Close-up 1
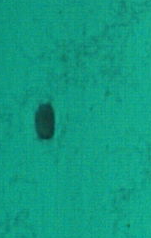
Digitized Pap smear, conventional preparation.
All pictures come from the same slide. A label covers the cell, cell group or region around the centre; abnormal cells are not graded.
Read as not interpretable.
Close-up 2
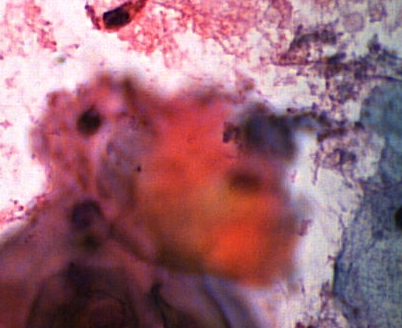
Seen here: not interpretable.
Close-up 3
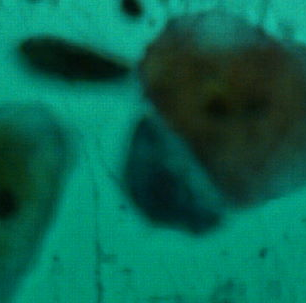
Classified as not interpretable.
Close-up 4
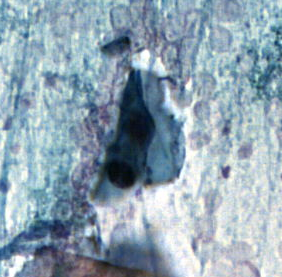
Read as not interpretable.
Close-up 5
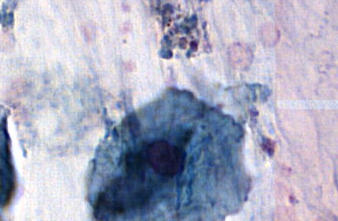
Seen here: not interpretable.
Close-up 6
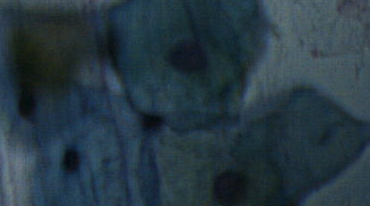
Classified as not interpretable.
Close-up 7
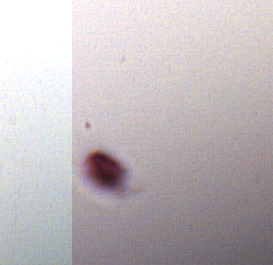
Seen here: not interpretable.
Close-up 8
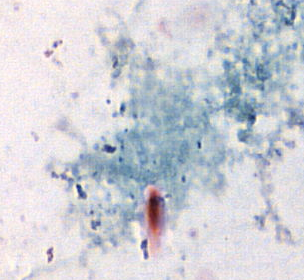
Read as not interpretable.